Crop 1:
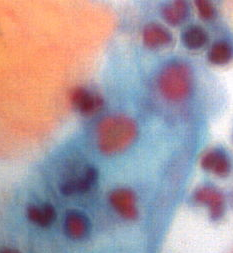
Papanicolaou-stained cervical smear.
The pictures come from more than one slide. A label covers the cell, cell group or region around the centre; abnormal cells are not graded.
Screening result: not interpretable
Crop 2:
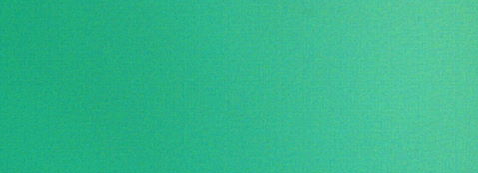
Screening result: not interpretable